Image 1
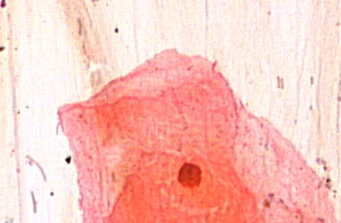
Cervical cytology (conventional smear), Papanicolaou stain.
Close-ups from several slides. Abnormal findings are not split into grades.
Seen here: no epithelial abnormality (NILM).
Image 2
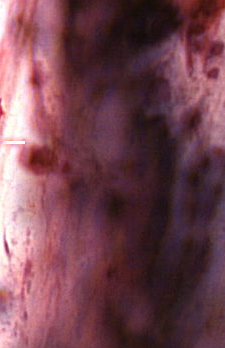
Interpretation: not suitable for evaluation.
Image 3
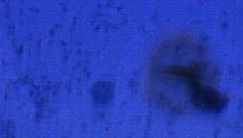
Interpretation: not suitable for evaluation.